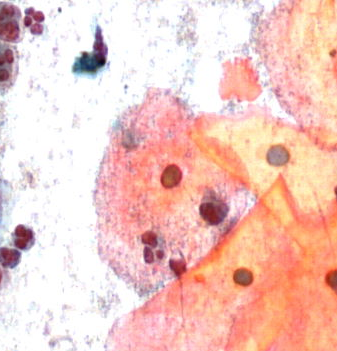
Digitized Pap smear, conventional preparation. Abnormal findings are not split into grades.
Read as normal cells (NILM).